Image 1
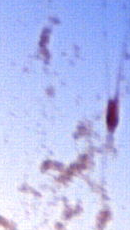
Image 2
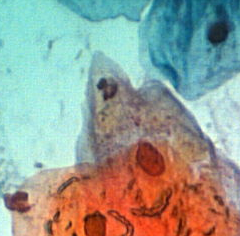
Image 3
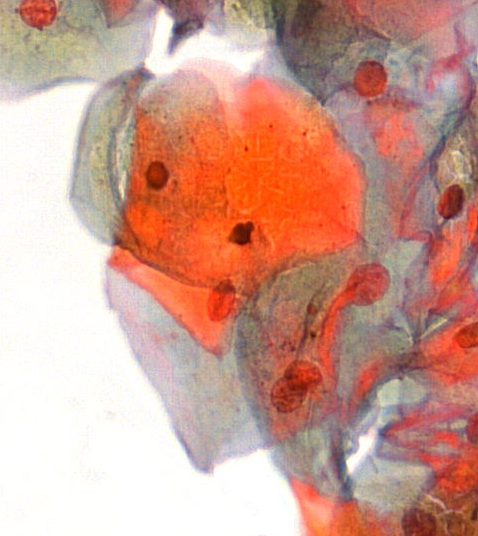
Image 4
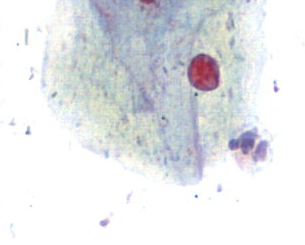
Digitized Pap smear, conventional preparation.
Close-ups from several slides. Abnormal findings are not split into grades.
Image 1: unsuitable for assessment
Image 2: normal cells (NILM)
Image 3: normal cells (NILM)
Image 4: normal cells (NILM)